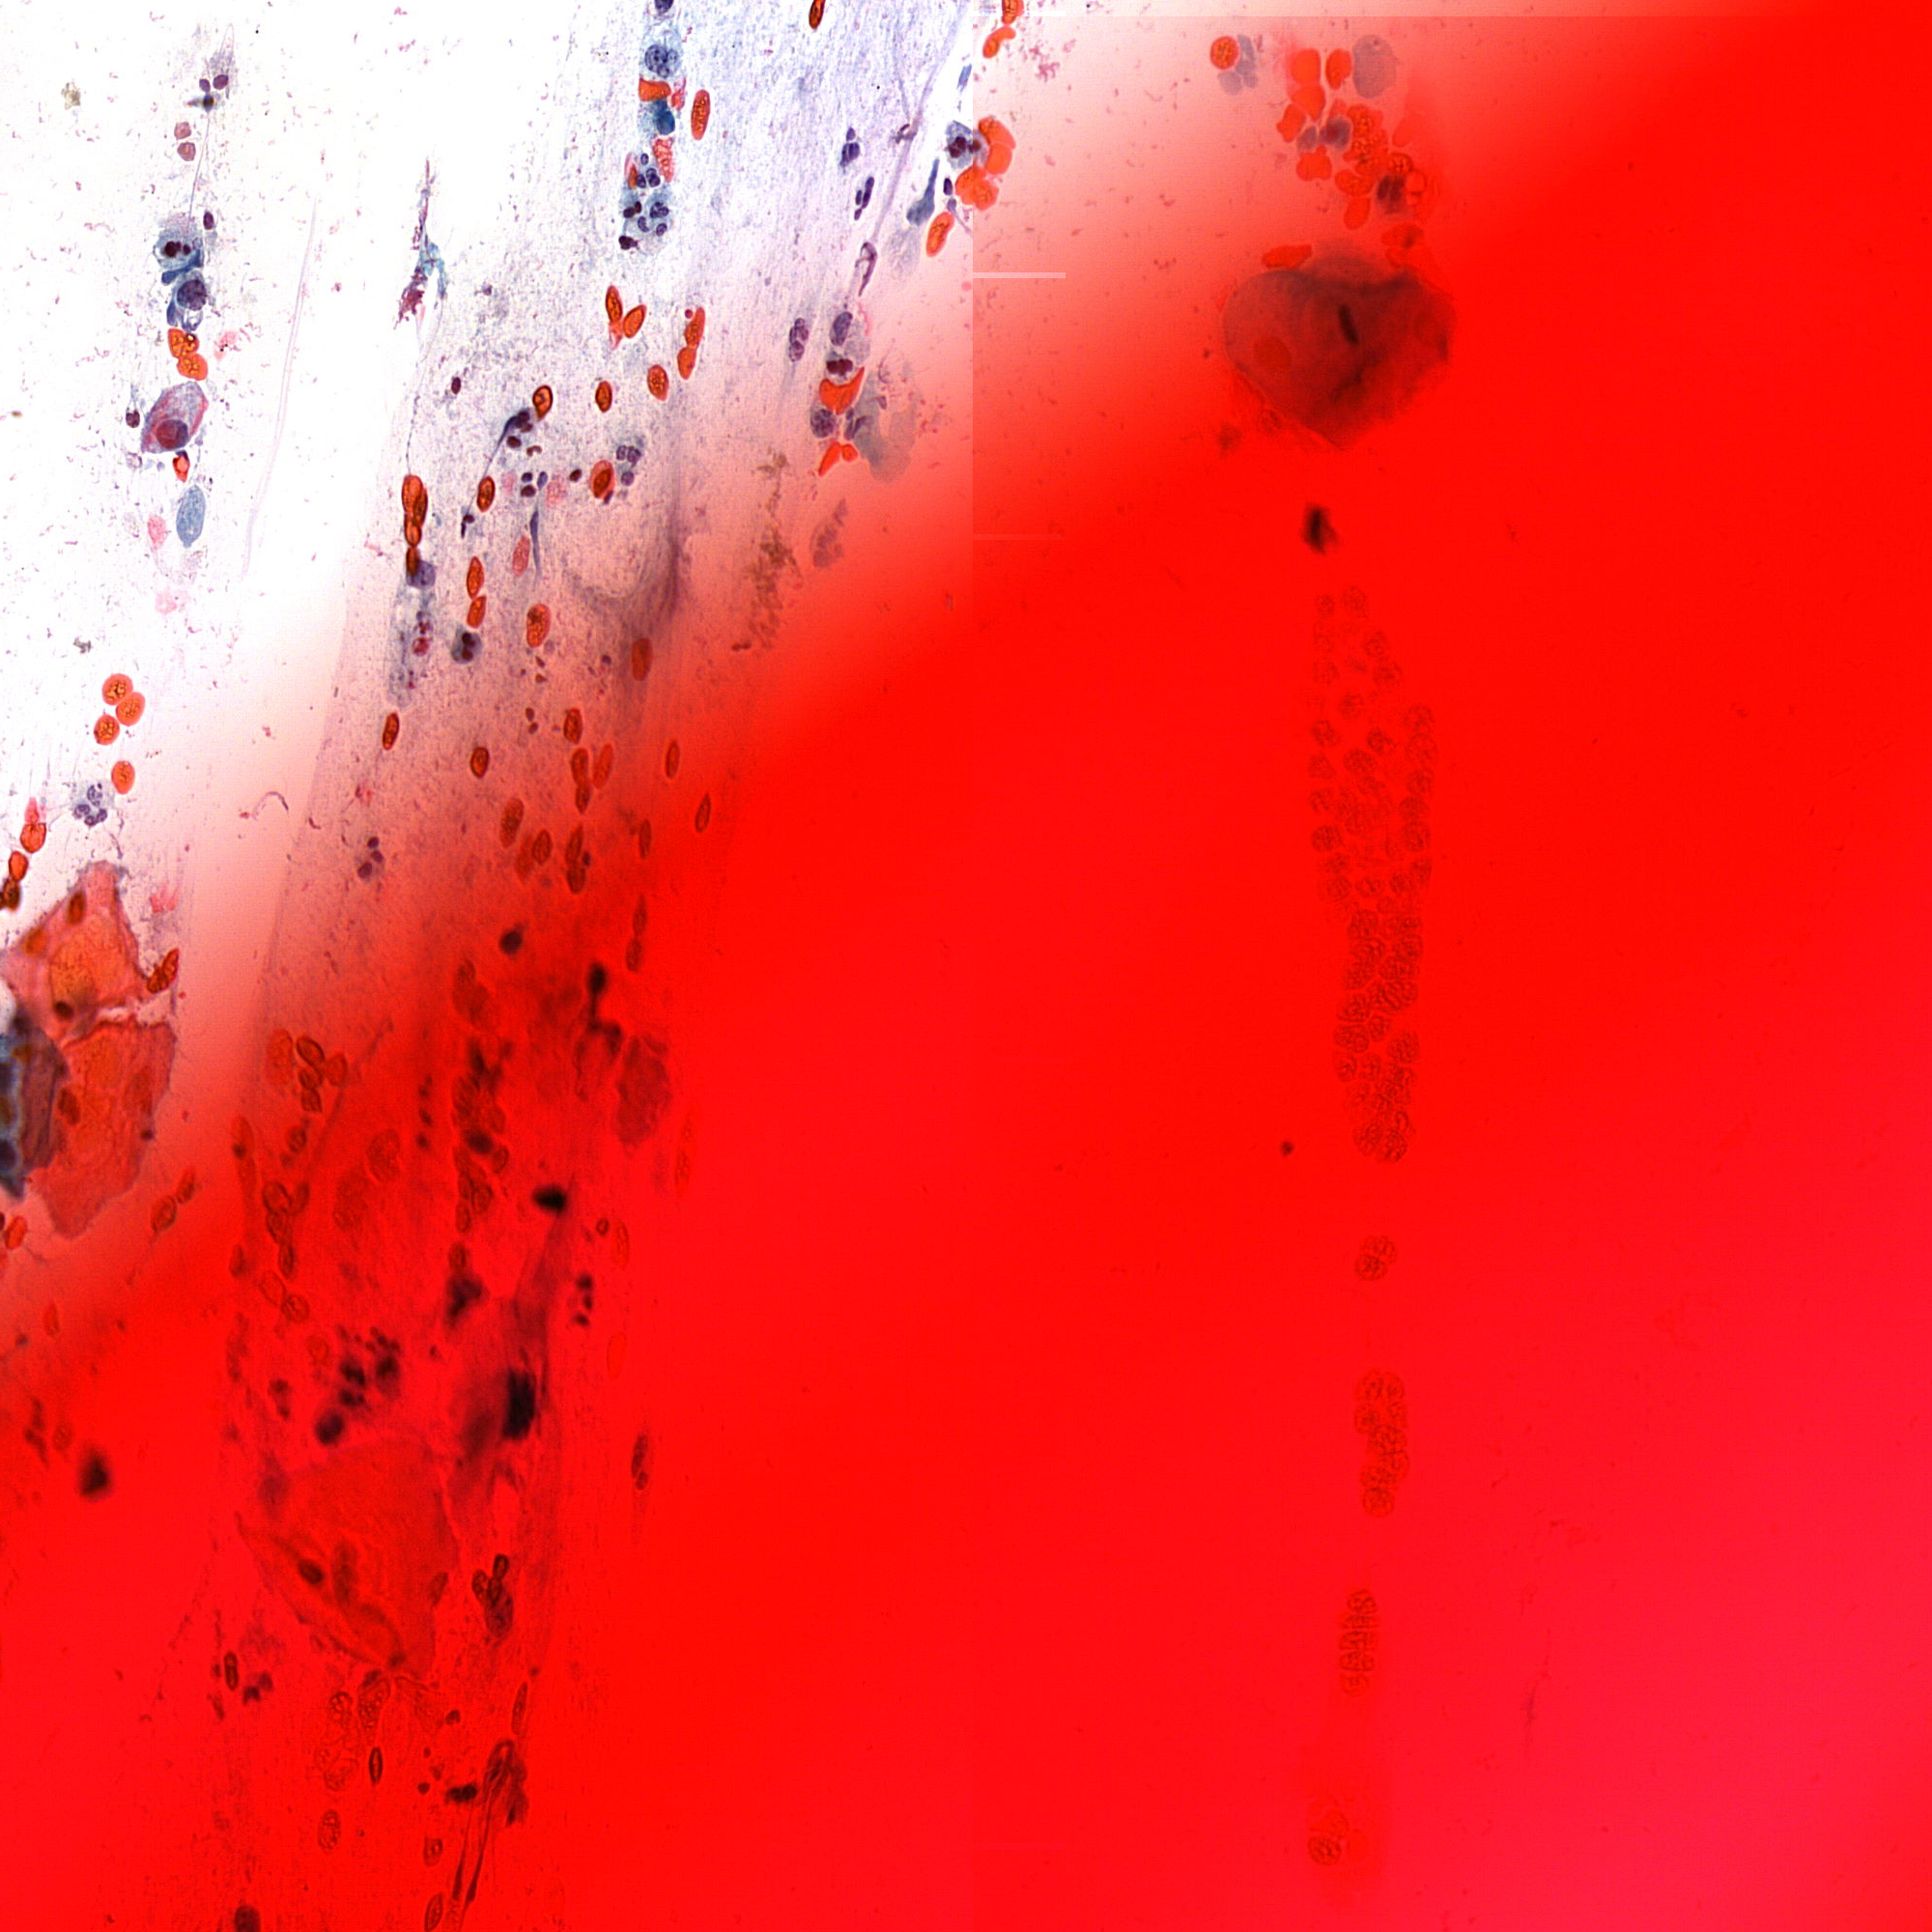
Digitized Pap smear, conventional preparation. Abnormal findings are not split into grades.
{"screening_result": "not interpretable"}